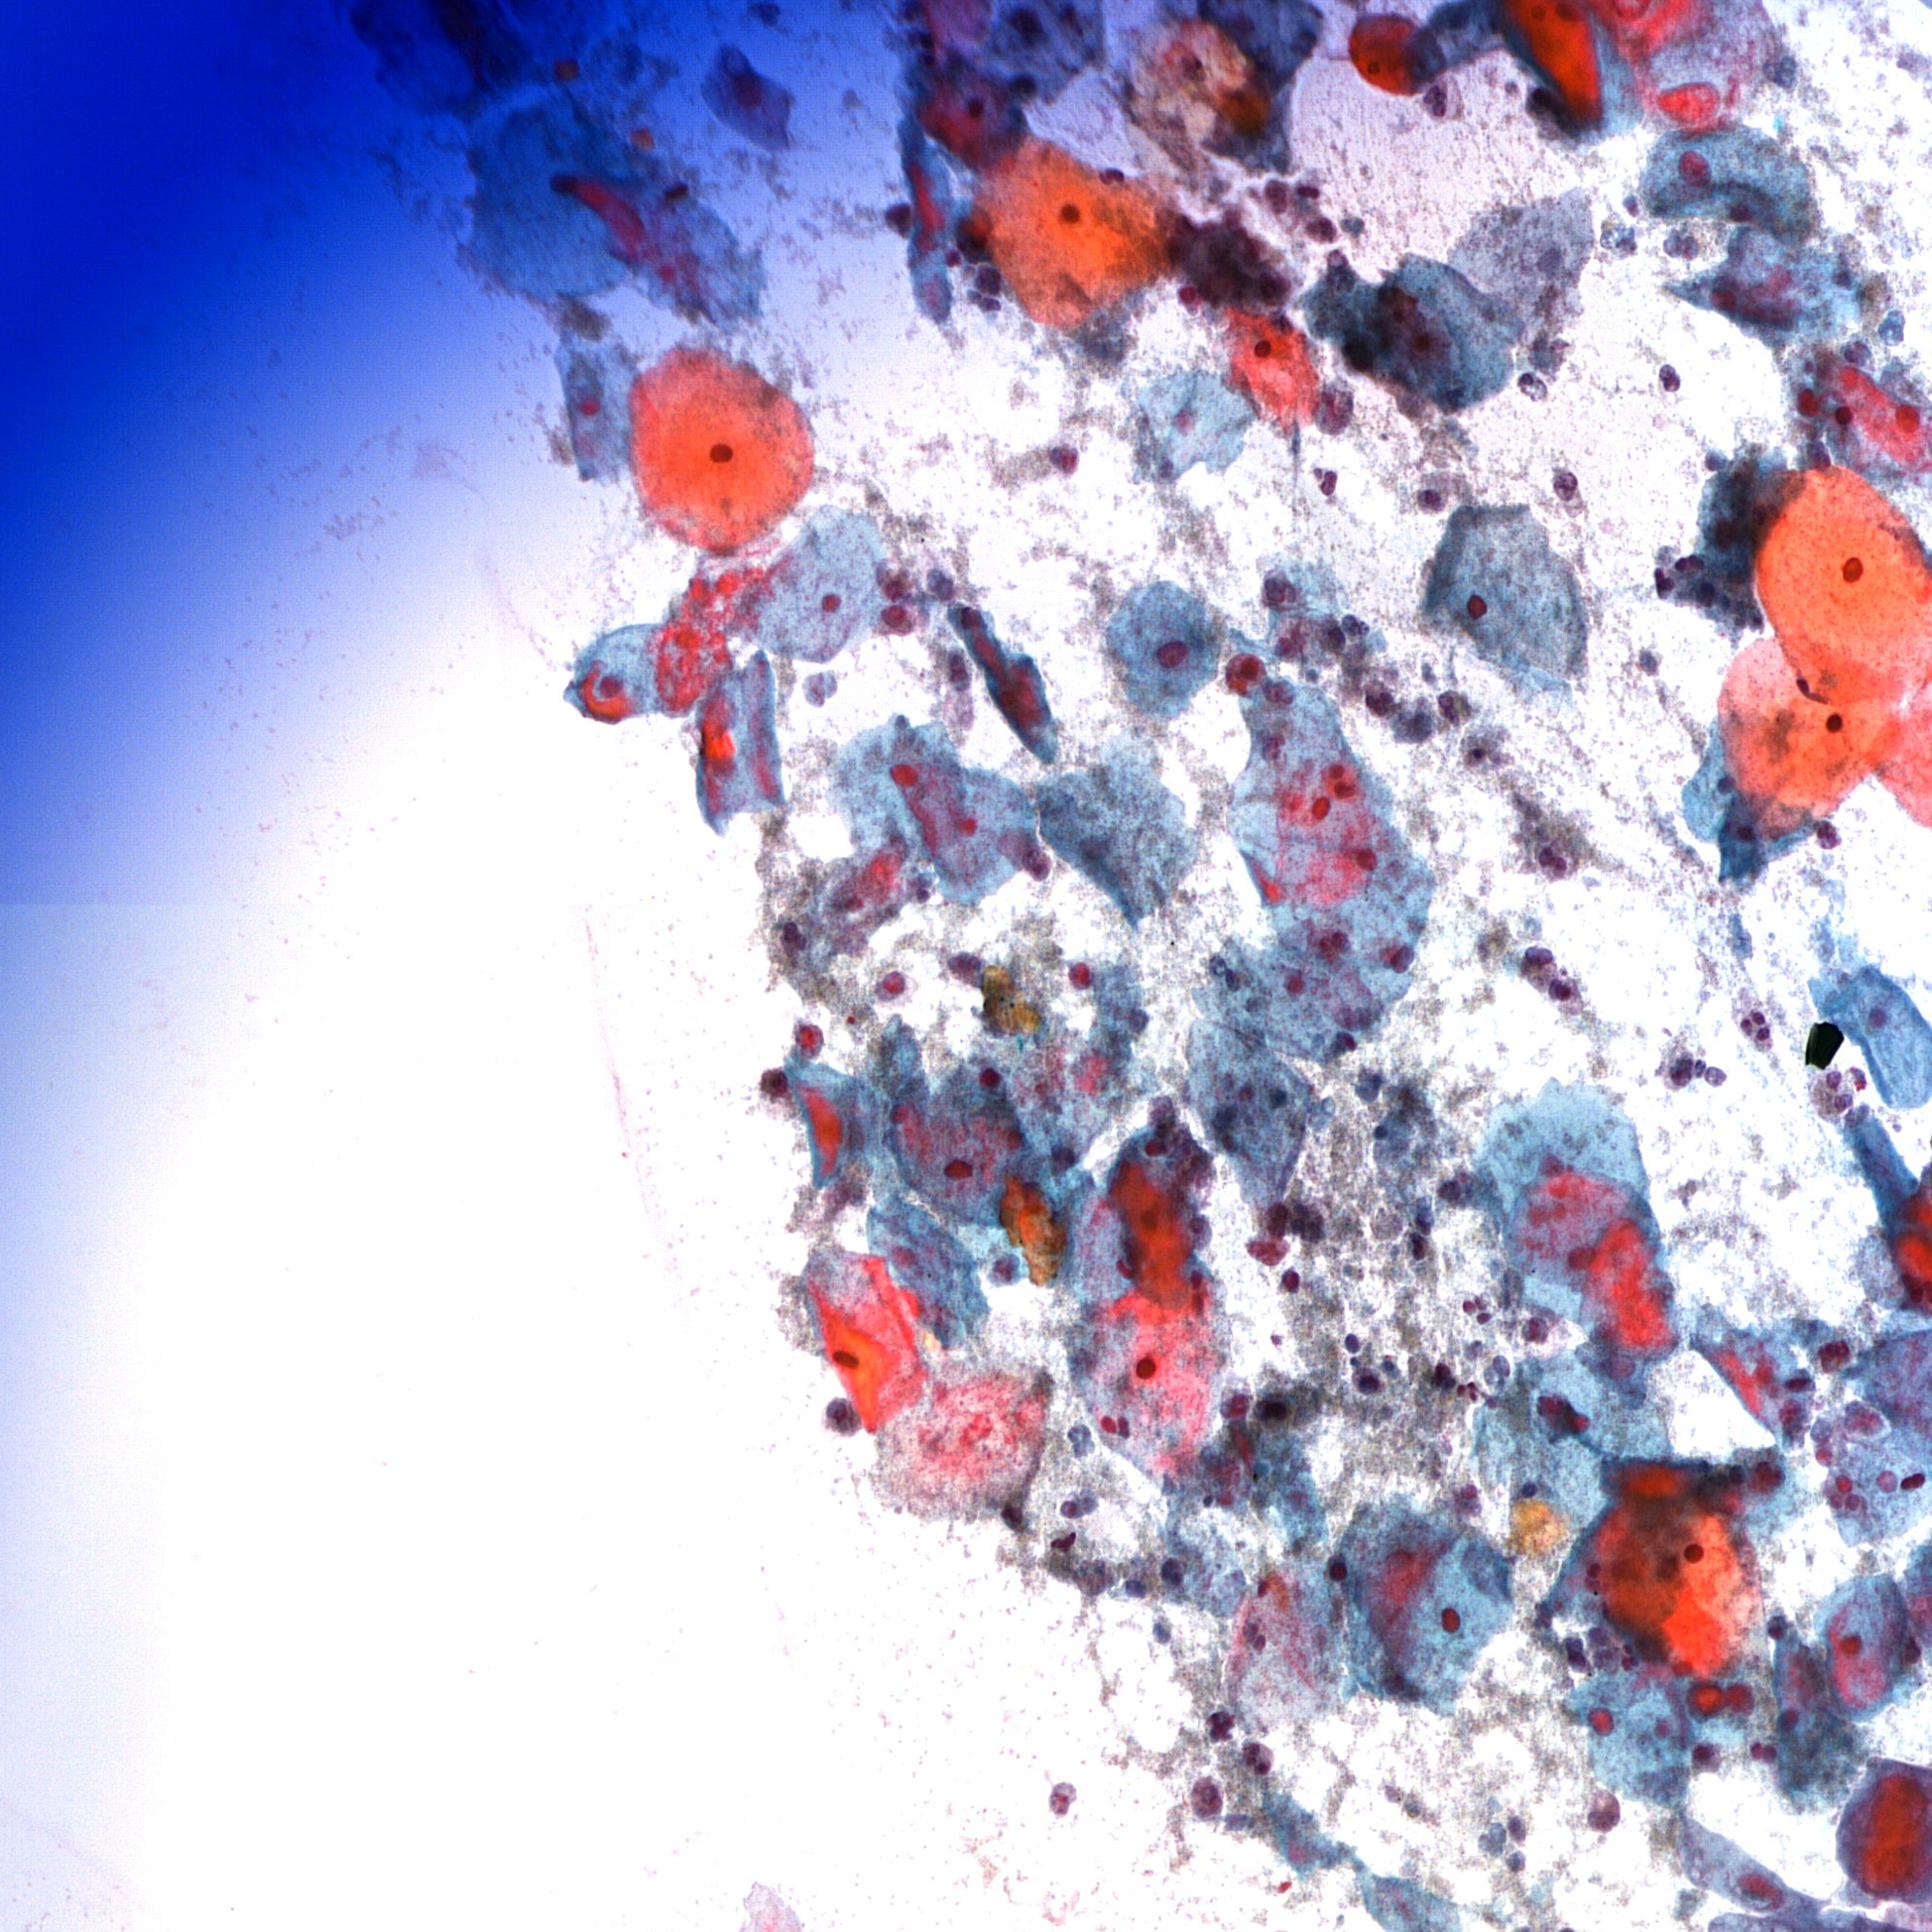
Conventional Pap smear, Papanicolaou stain, scanned with a 20x objective.
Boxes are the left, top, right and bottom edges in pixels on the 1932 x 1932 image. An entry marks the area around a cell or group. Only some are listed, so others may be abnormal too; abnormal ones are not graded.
Normal, NILM: left=1385, top=0, right=1702, bottom=199
Unsuitable for assessment: left=487, top=0, right=781, bottom=143; left=0, top=0, right=493, bottom=234; left=1434, top=180, right=1645, bottom=396; left=1802, top=1083, right=1932, bottom=1293; left=1051, top=1443, right=1334, bottom=1698; left=1694, top=1818, right=1930, bottom=1931